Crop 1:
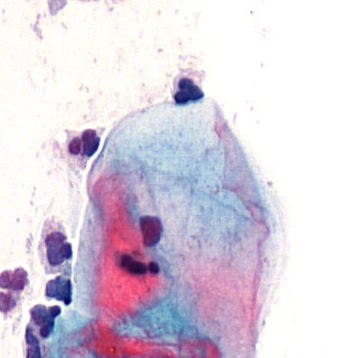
Papanicolaou-stained cervical smear.
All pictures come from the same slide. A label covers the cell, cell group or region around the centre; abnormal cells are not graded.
Seen here: no epithelial abnormality (NILM).
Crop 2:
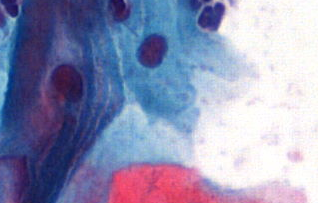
Read as no epithelial abnormality (NILM).
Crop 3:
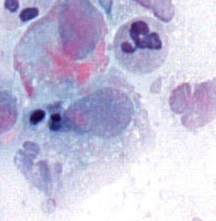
Classified as epithelial cell abnormality.